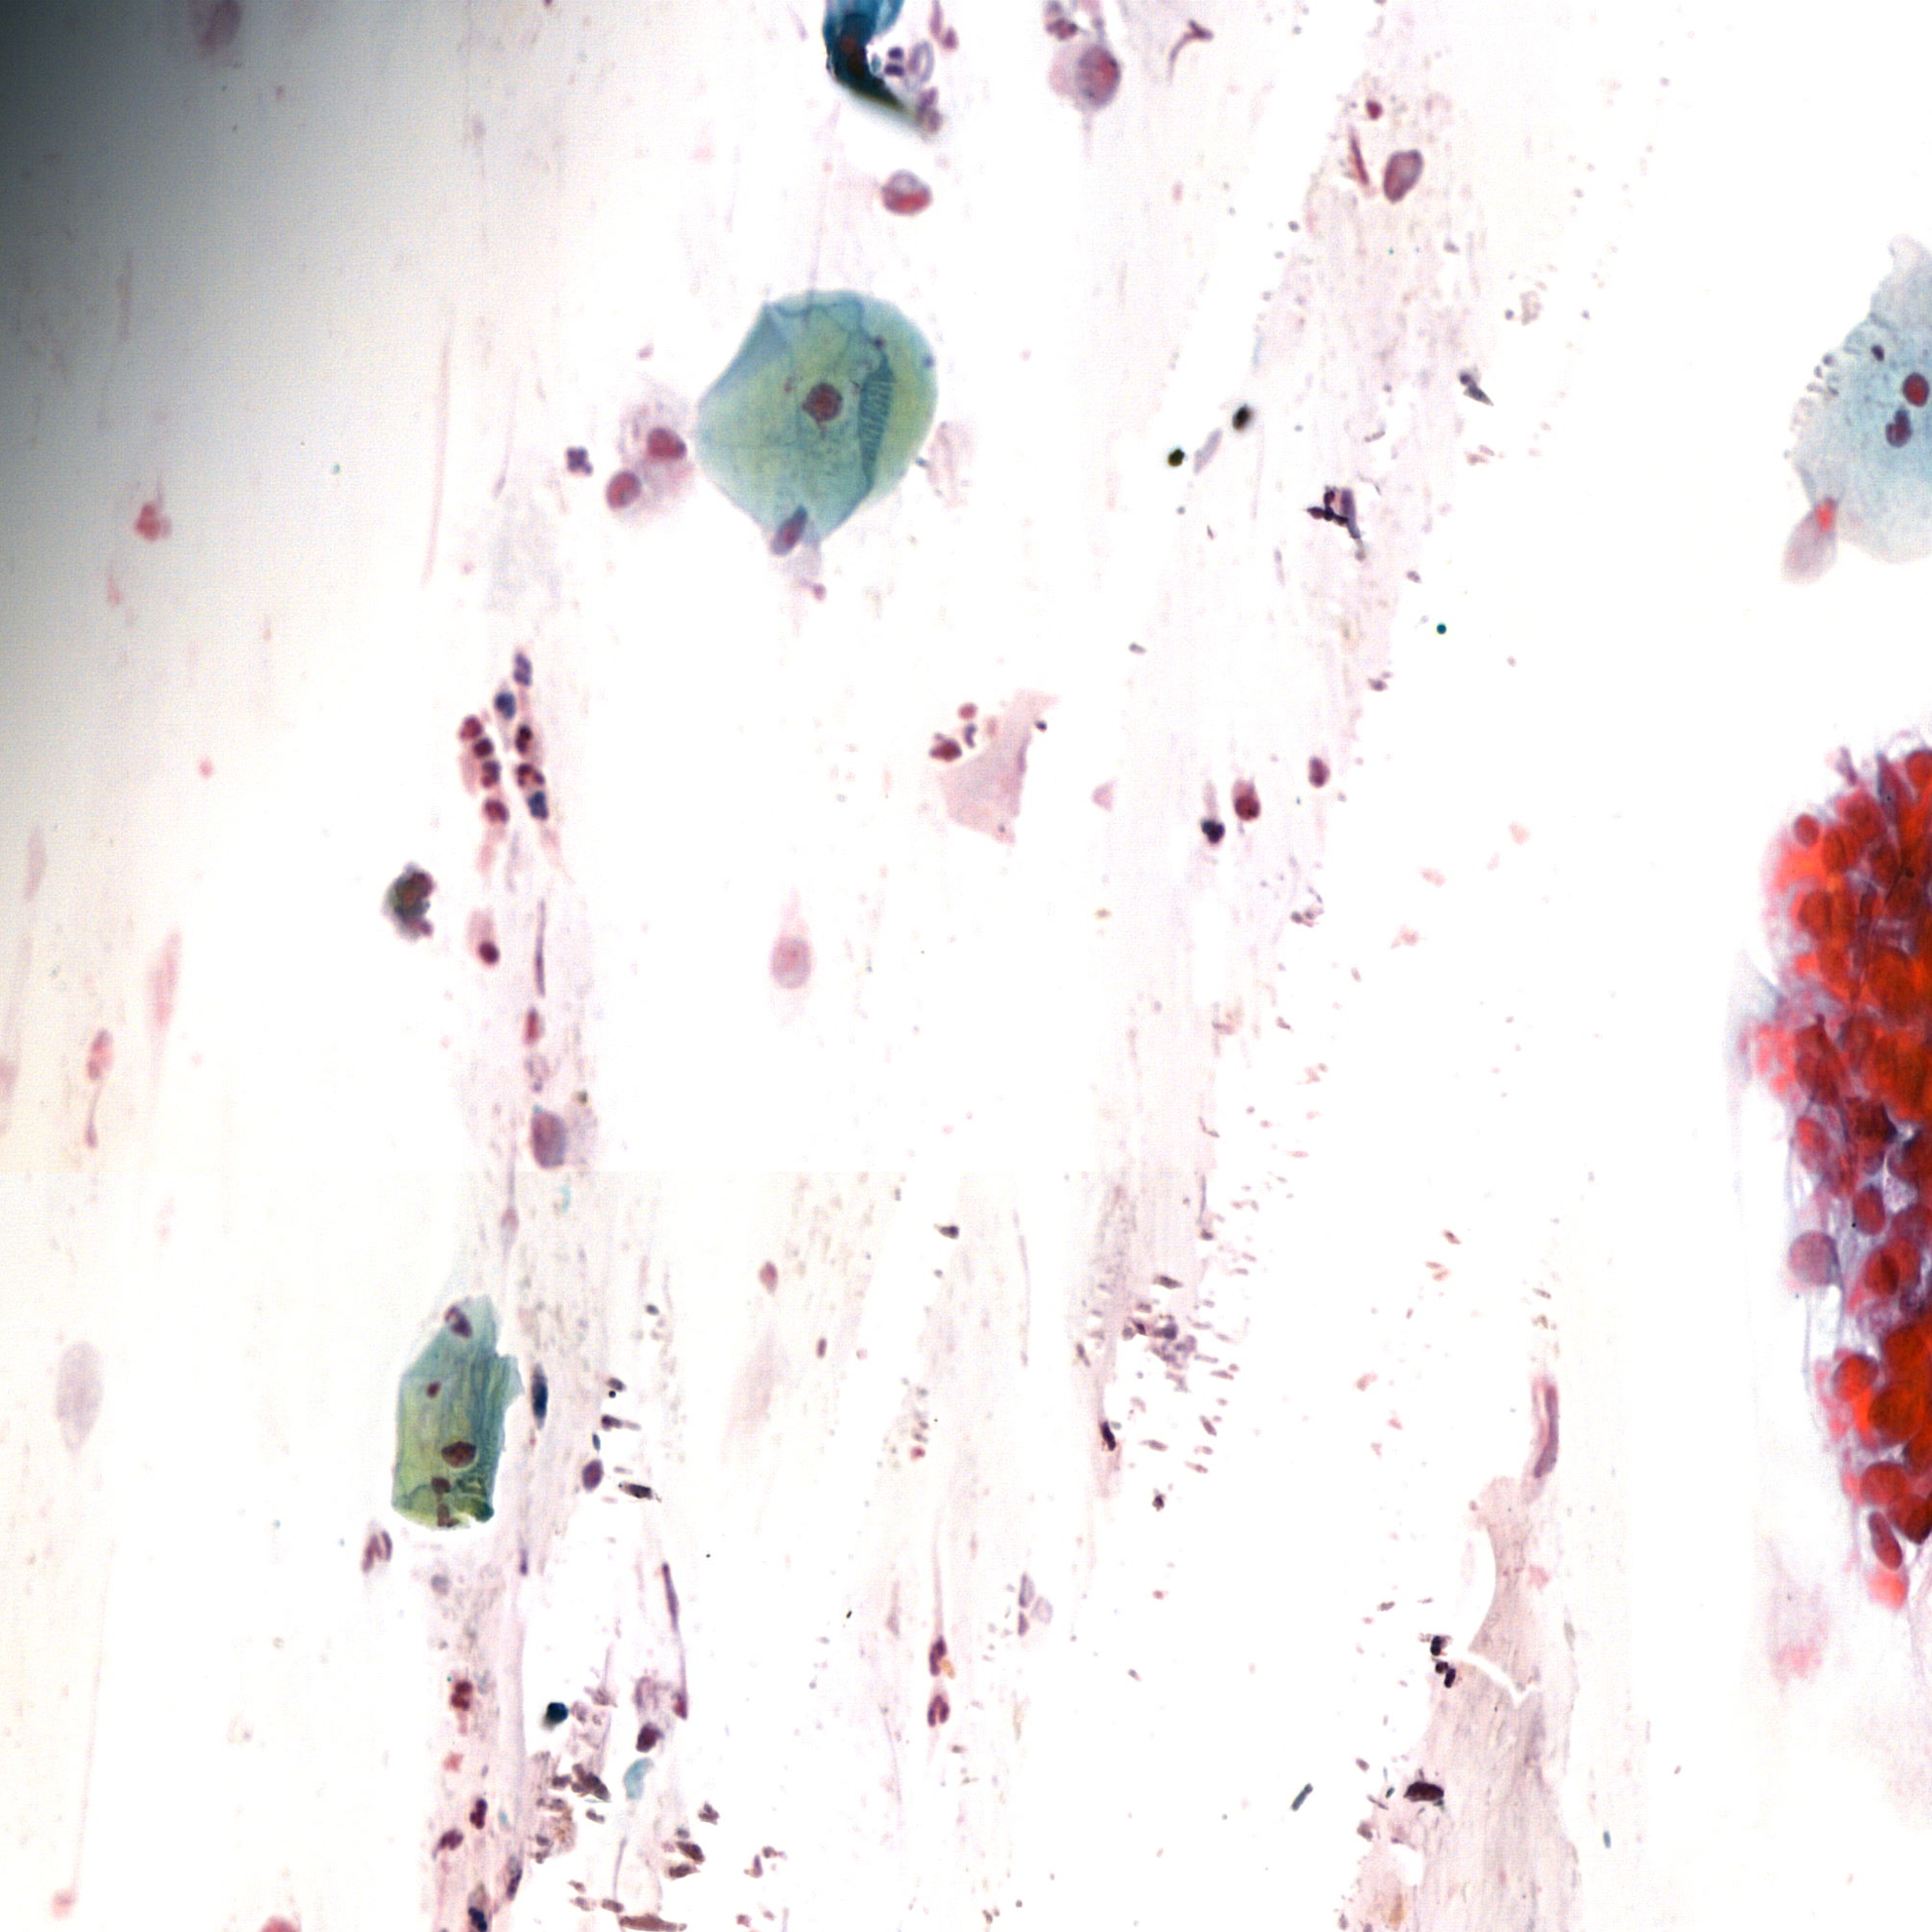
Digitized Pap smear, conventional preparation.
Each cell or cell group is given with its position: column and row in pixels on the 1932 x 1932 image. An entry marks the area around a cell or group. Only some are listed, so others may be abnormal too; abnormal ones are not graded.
Abnormal cells (epithelial cell abnormality): column 1851, row 972; column 1877, row 1472
Normal, NILM: column 817, row 414; column 656, row 464